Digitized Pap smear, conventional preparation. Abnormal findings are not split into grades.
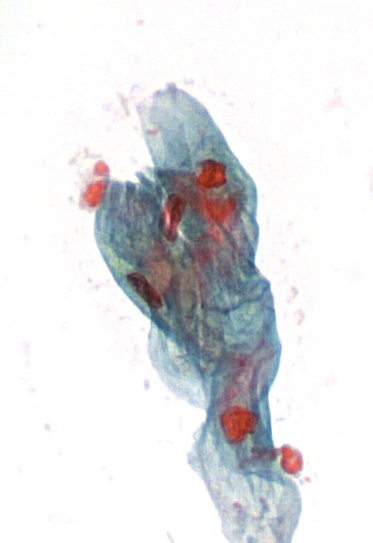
Read as no epithelial abnormality (NILM).